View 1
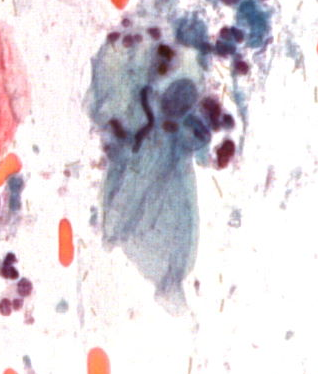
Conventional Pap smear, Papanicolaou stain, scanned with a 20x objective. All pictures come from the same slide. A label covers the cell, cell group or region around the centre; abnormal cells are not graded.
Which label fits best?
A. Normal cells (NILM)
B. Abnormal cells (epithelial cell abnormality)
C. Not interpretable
C. Not interpretable
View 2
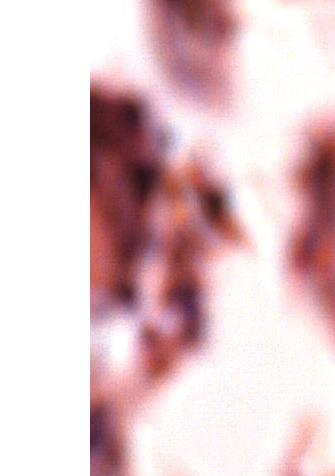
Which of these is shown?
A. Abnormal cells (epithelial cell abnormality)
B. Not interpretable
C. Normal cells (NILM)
B. Not interpretable
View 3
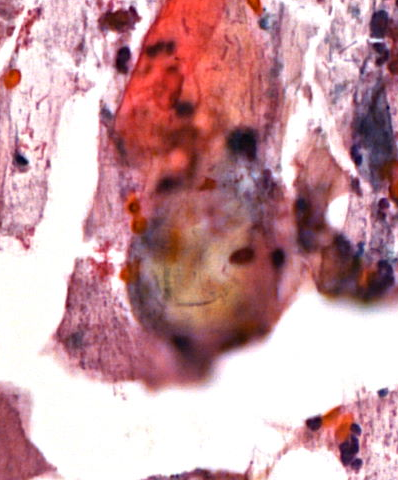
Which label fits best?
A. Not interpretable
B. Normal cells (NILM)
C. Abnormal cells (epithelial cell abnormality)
A. Not interpretable